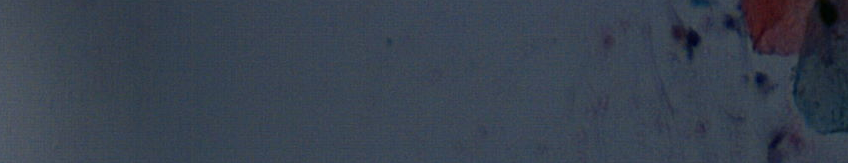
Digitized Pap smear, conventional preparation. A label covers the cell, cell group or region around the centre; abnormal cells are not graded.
Read as unsuitable for assessment.